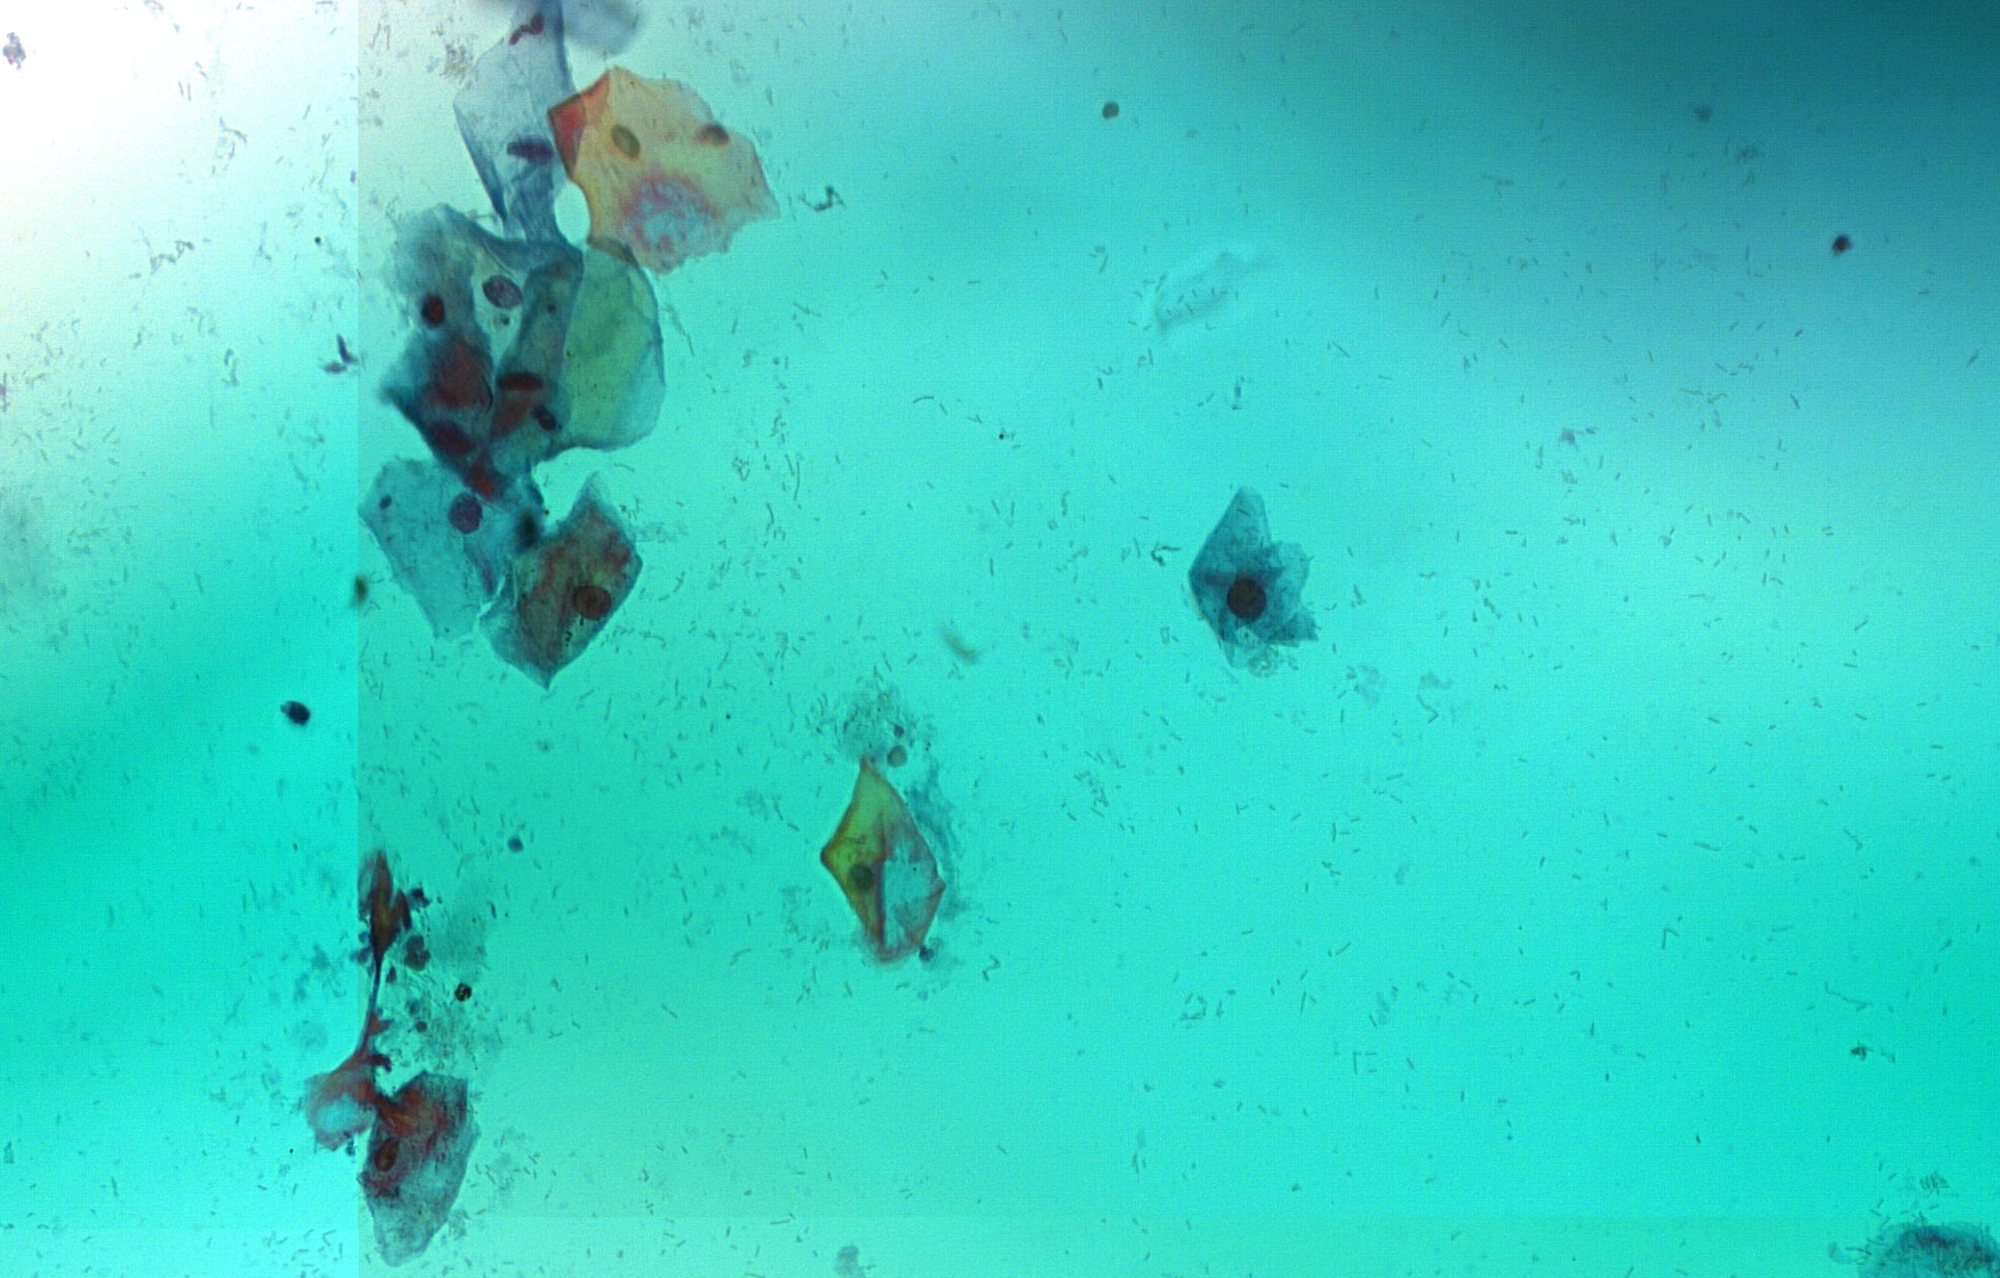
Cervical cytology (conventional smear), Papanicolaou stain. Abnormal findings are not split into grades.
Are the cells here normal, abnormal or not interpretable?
Read as not interpretable.